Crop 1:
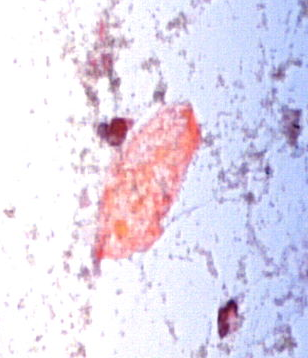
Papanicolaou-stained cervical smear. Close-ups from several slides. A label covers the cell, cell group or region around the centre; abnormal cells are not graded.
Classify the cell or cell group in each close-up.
Interpretation: unsuitable for assessment.
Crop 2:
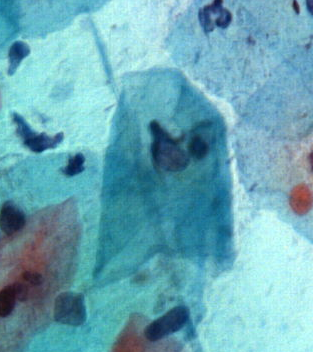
Seen here: no epithelial abnormality (NILM).